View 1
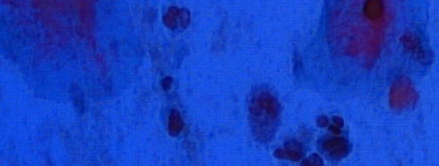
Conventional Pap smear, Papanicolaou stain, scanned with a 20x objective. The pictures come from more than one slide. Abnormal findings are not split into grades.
{"screening_result": "not interpretable"}
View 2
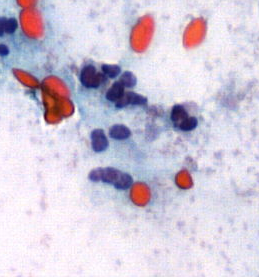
{"screening_result": "not interpretable"}
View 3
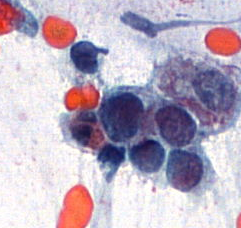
{"screening_result": "abnormal cells (epithelial cell abnormality)"}
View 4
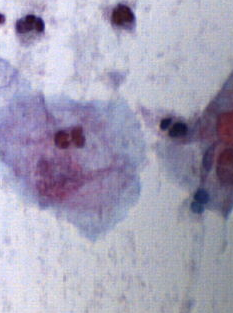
{"screening_result": "not interpretable"}